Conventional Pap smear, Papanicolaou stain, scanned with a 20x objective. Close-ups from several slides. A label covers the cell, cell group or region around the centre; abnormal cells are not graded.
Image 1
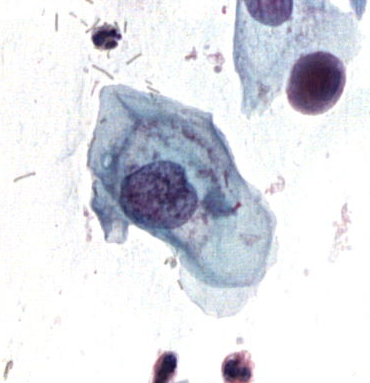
{"screening_result": "abnormal cells (epithelial cell abnormality)"}
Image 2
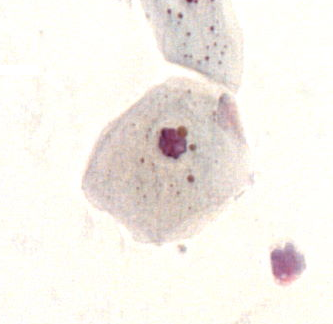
{"screening_result": "normal cells (NILM)"}
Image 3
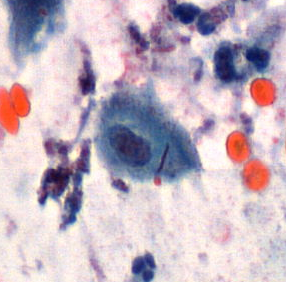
{"screening_result": "normal cells (NILM)"}
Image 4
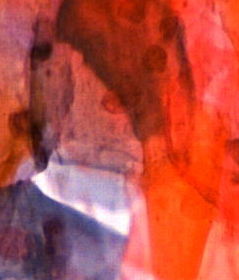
{"screening_result": "not interpretable"}
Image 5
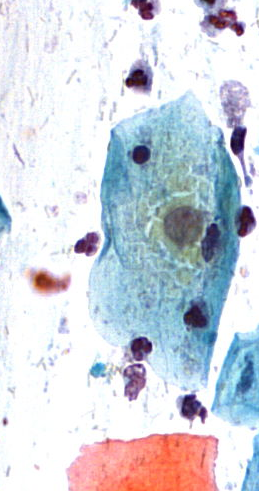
{"screening_result": "normal cells (NILM)"}
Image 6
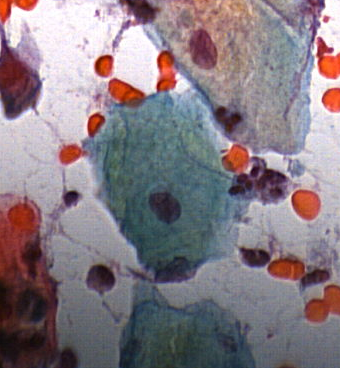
{"screening_result": "normal cells (NILM)"}
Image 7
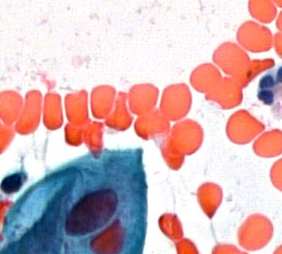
{"screening_result": "abnormal cells (epithelial cell abnormality)"}
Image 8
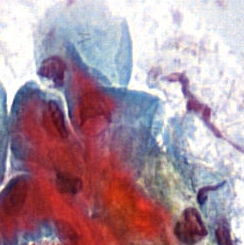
{"screening_result": "normal cells (NILM)"}